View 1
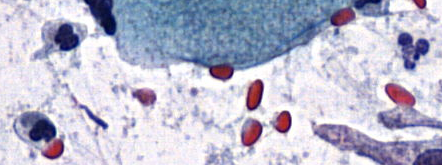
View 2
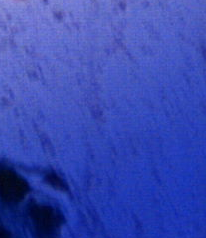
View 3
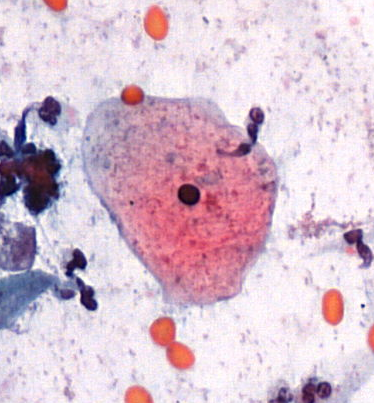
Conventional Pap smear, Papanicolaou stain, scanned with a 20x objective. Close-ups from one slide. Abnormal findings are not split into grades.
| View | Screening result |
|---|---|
| 1 | not interpretable |
| 2 | not interpretable |
| 3 | normal, NILM |